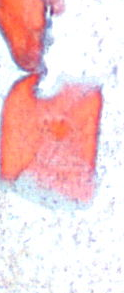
Conventional Pap smear, Papanicolaou stain, scanned with a 20x objective.
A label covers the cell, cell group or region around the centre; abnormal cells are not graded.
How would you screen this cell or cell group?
Interpretation: not suitable for evaluation.